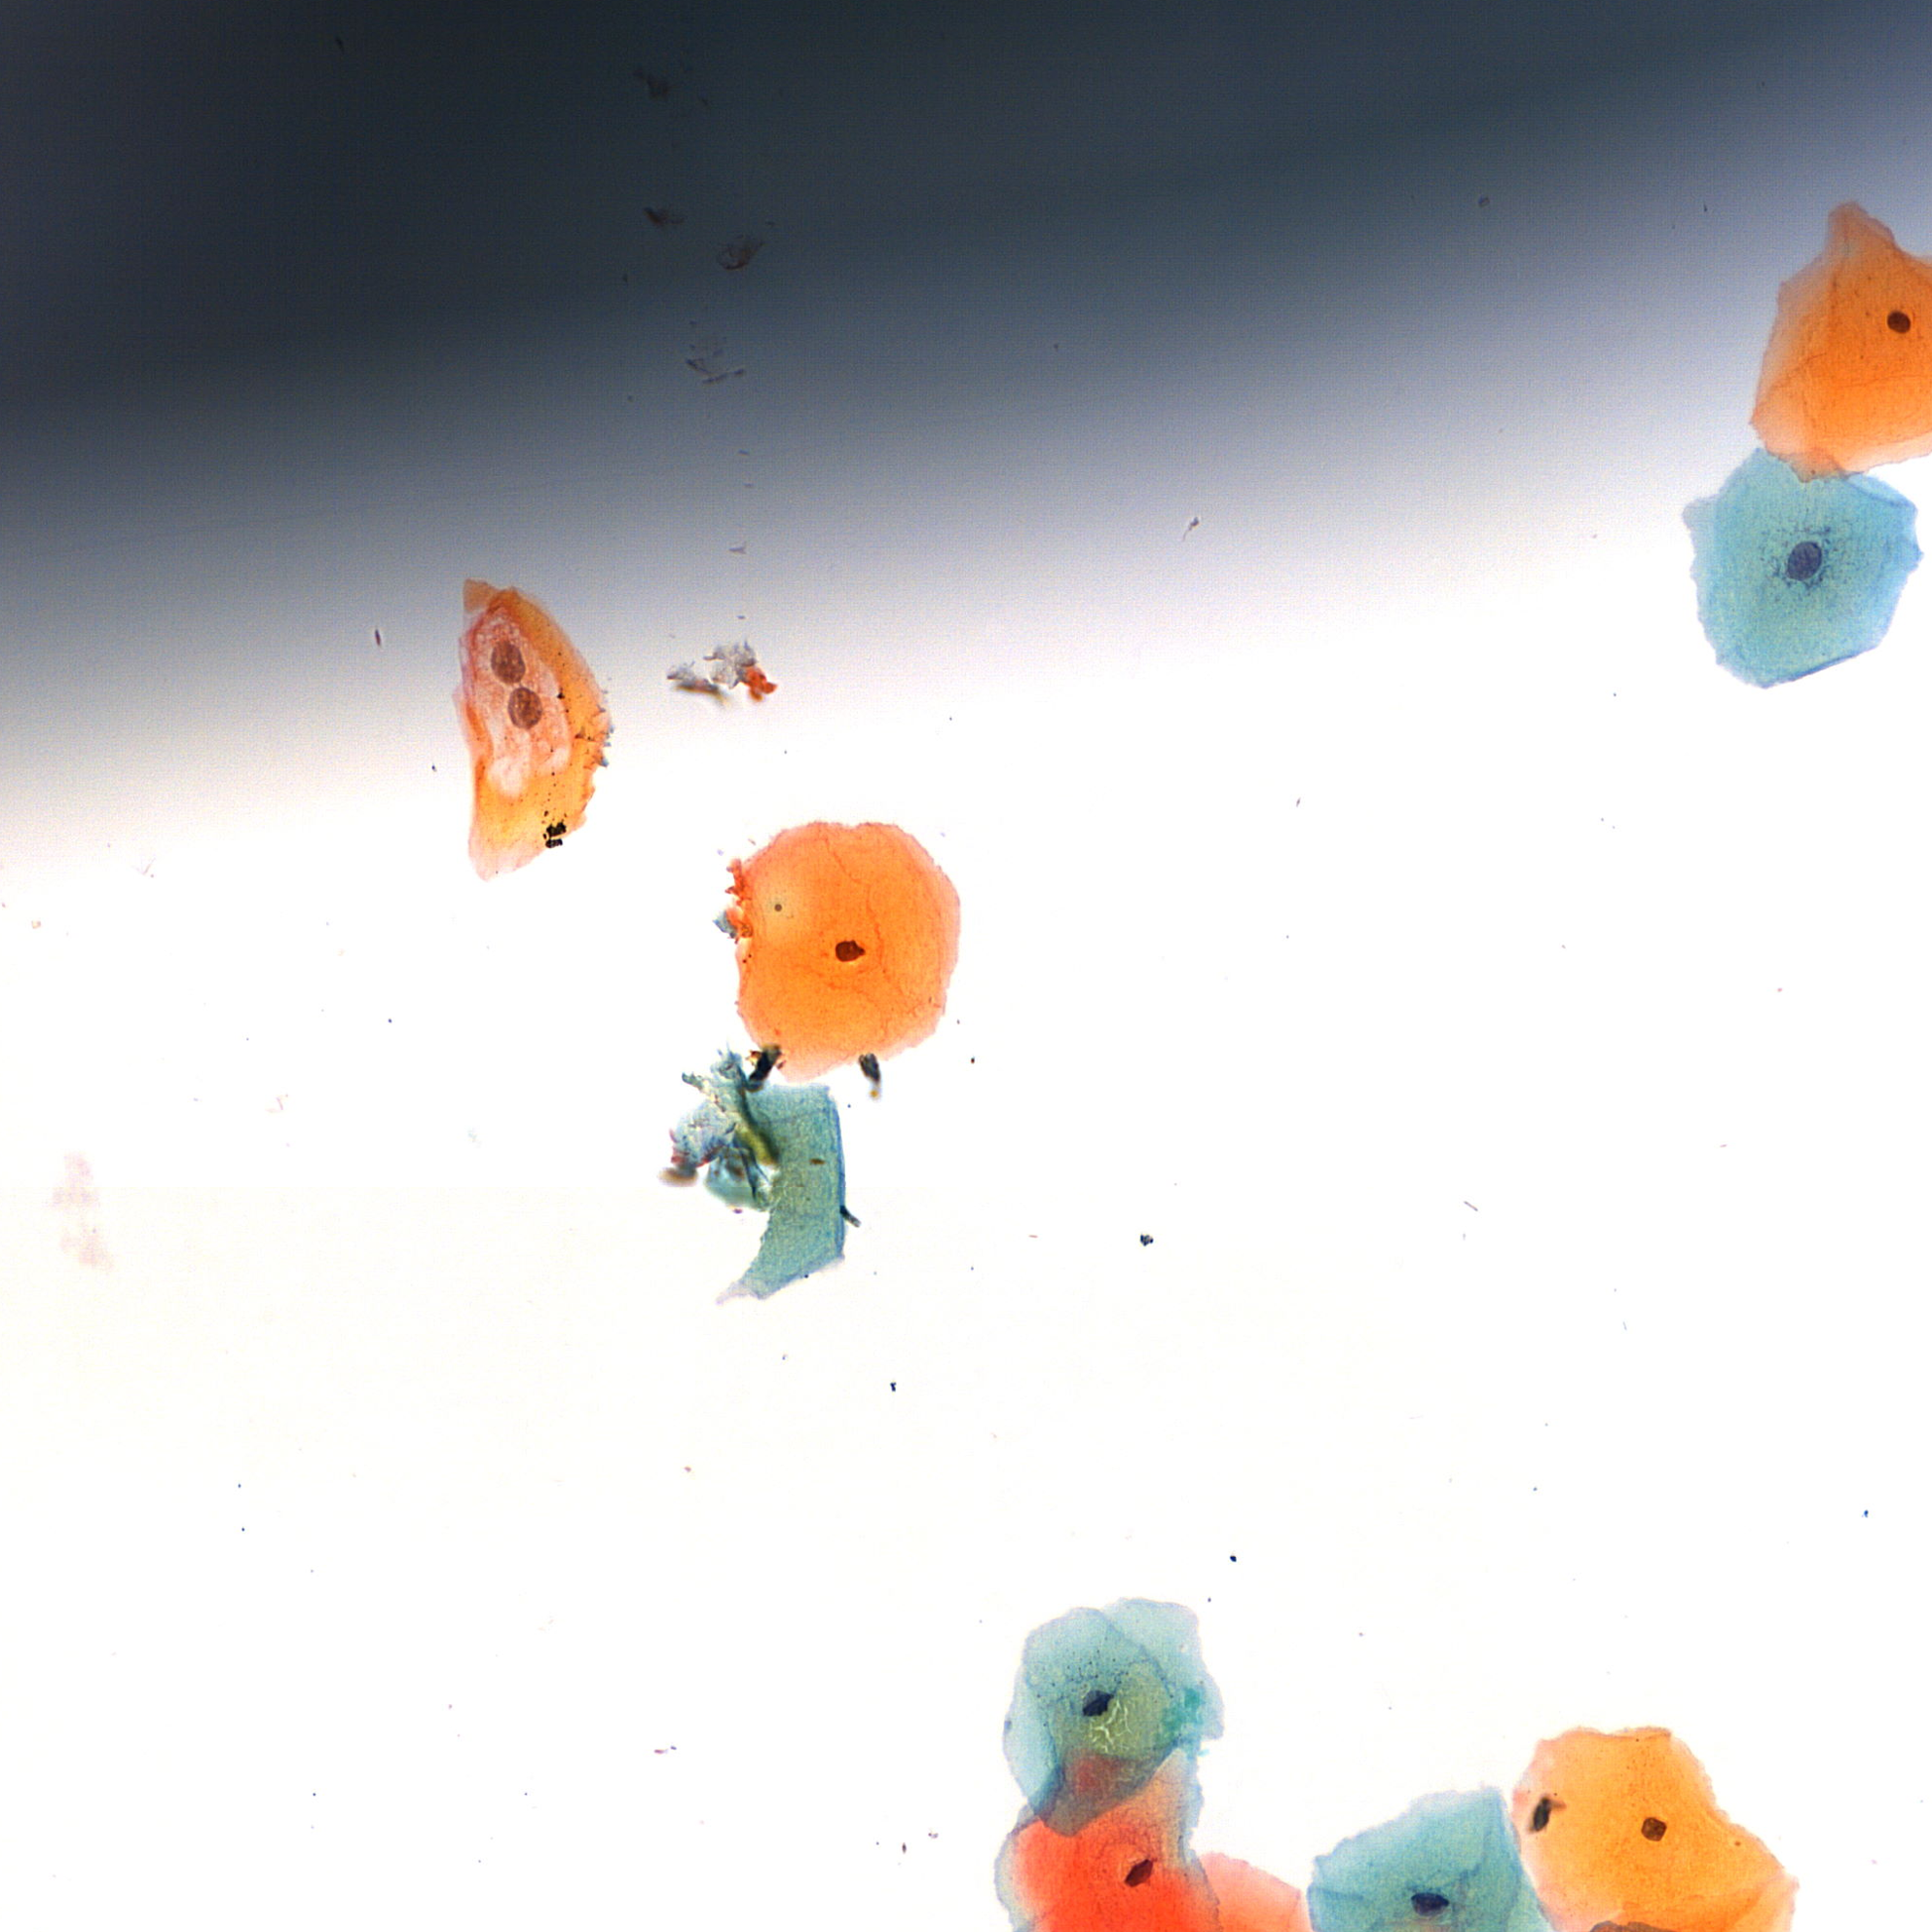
Papanicolaou-stained cervical smear.
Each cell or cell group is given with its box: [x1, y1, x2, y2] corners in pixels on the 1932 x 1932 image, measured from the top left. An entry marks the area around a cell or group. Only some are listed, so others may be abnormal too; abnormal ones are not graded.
Negative for intraepithelial lesion or malignancy (NILM) at [1689, 170, 1932, 543]
Epithelial cell abnormality at [367, 500, 709, 949]
Negative for intraepithelial lesion or malignancy (NILM) at [1221, 1705, 1605, 1932]